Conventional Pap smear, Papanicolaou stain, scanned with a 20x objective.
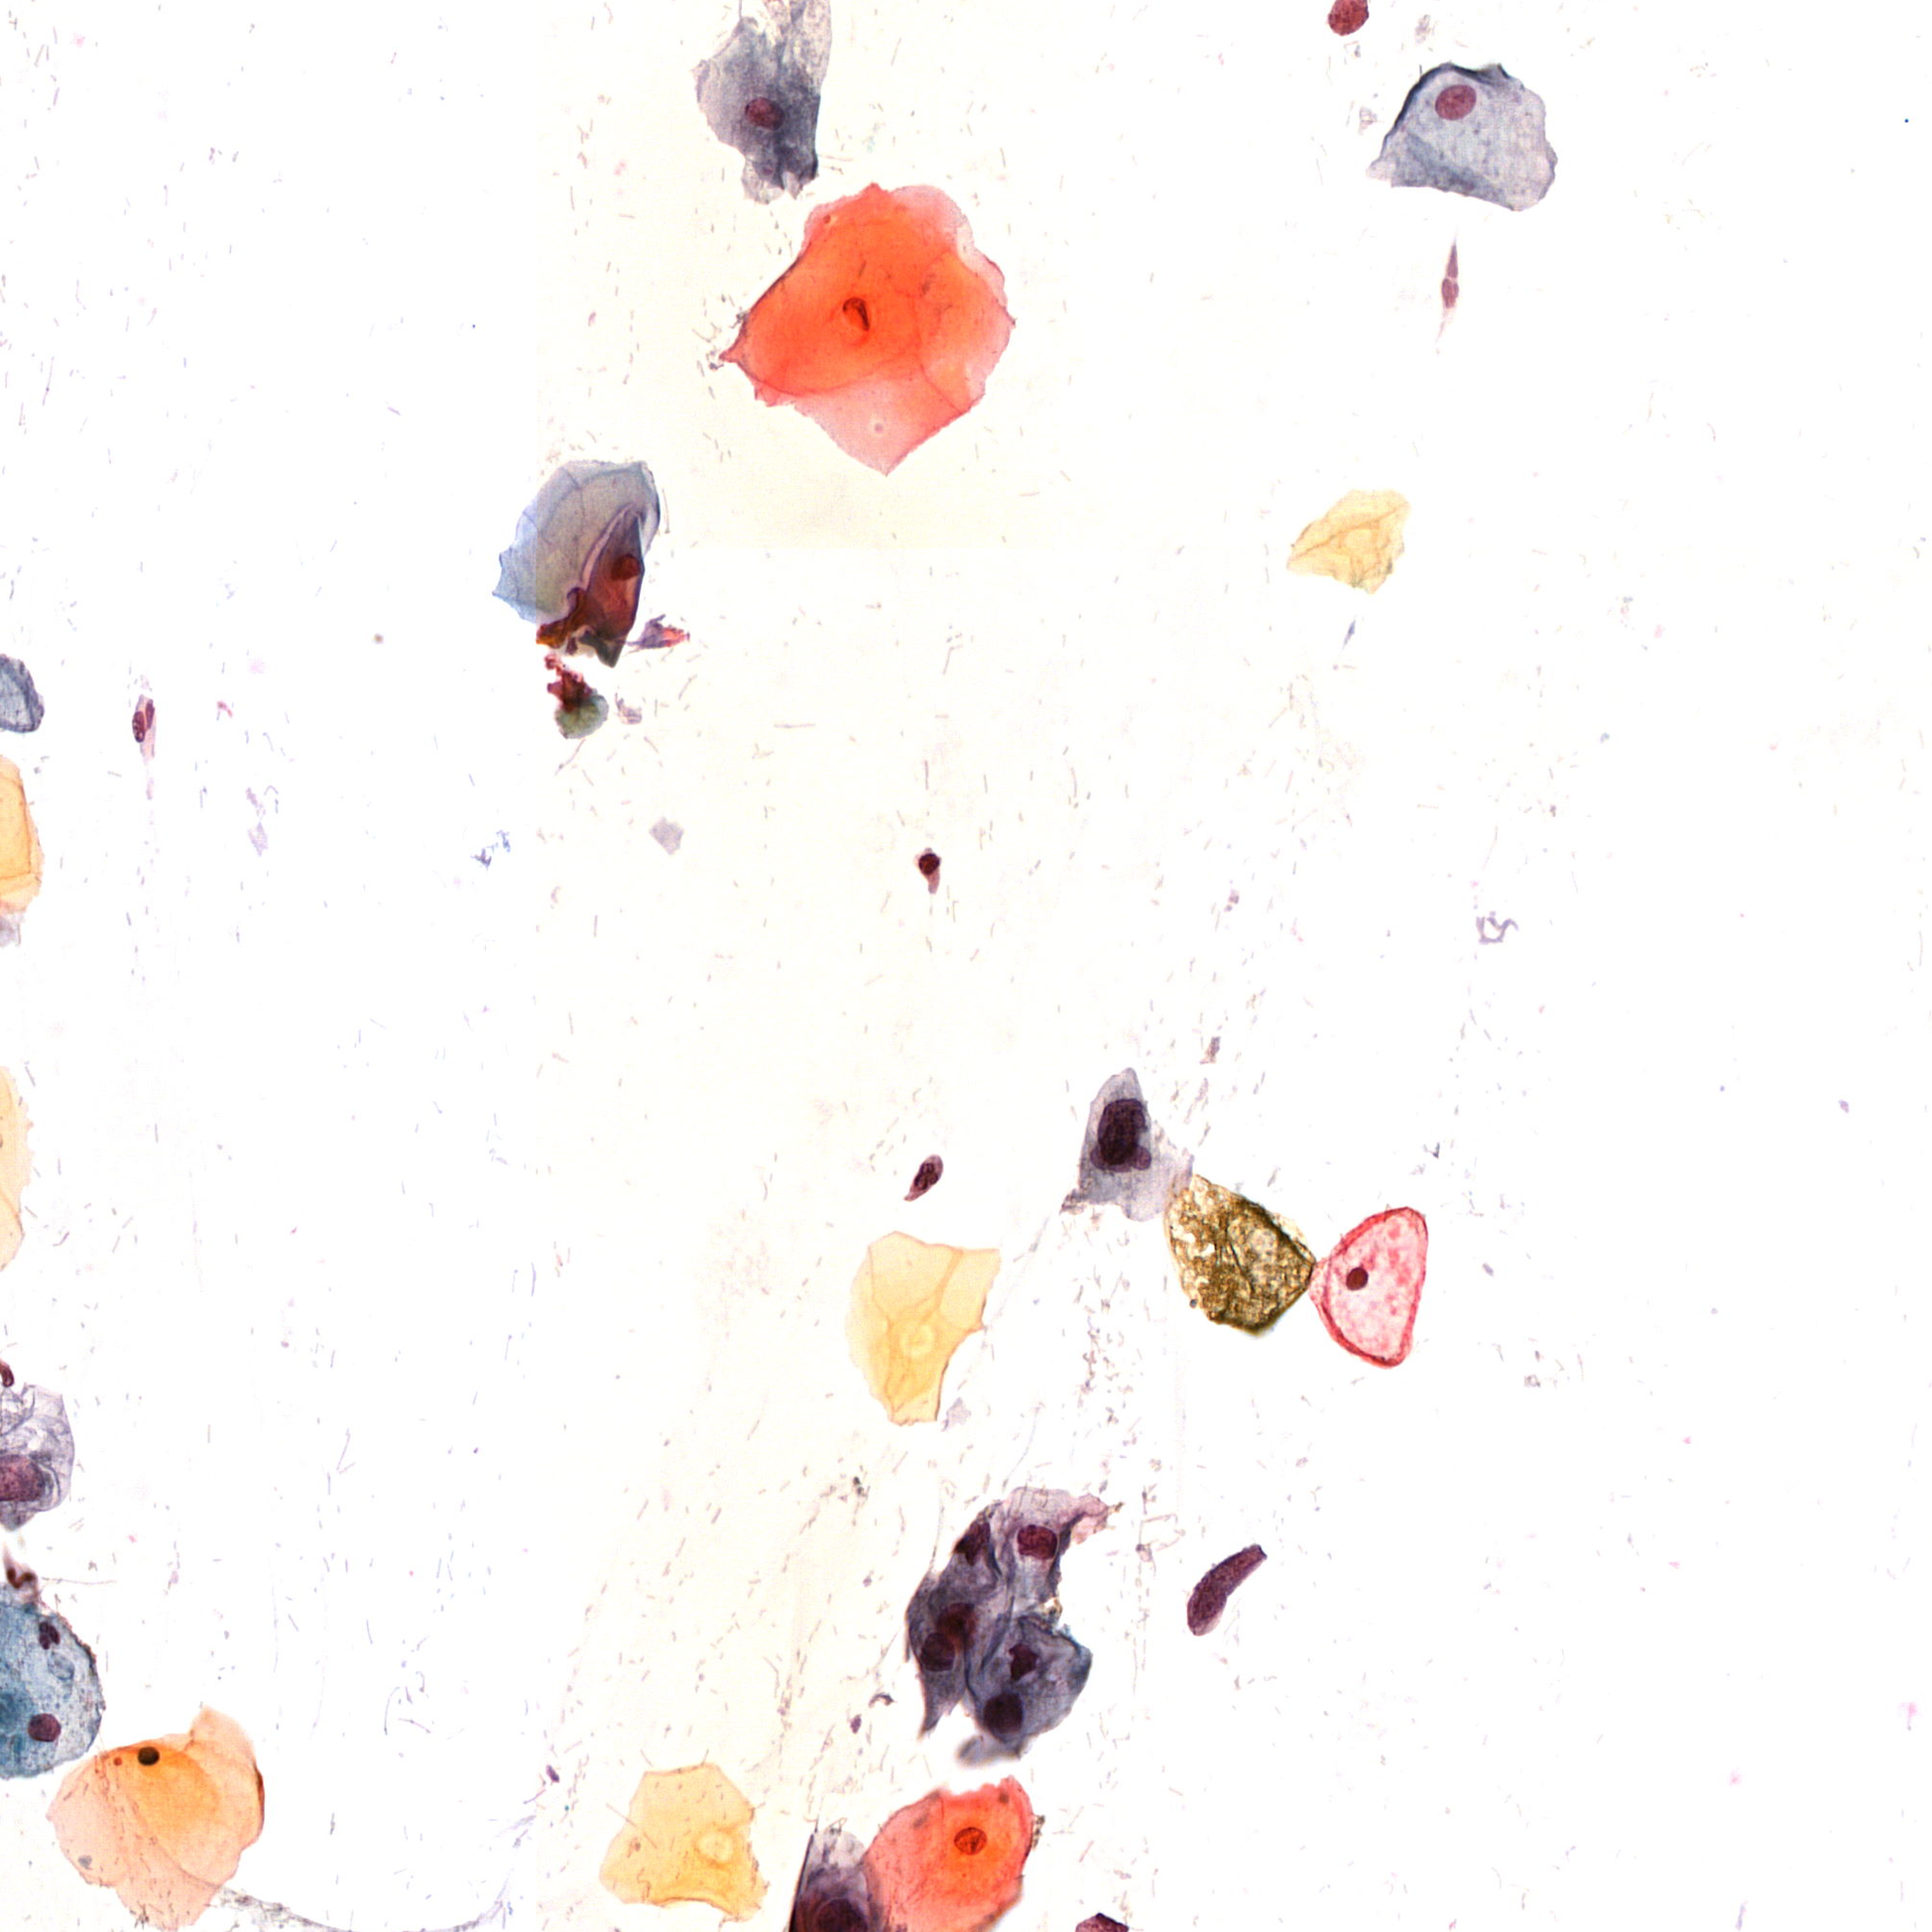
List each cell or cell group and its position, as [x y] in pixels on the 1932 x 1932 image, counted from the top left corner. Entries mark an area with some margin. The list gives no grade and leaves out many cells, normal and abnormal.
Normal cells (NILM) at [762 114]
Normal cells (NILM) at [1470 135]
Not interpretable at [581 559]
Normal cells (NILM) at [1251 1262]
Normal cells (NILM) at [49 1684]